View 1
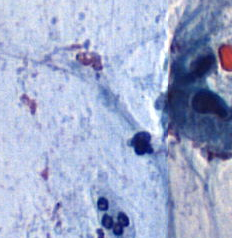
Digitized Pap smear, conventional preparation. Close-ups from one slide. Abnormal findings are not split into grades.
Screening result: unsuitable for assessment
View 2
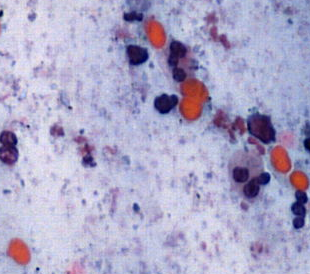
Screening result: unsuitable for assessment
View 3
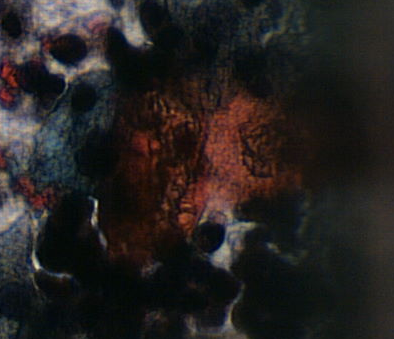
Screening result: unsuitable for assessment
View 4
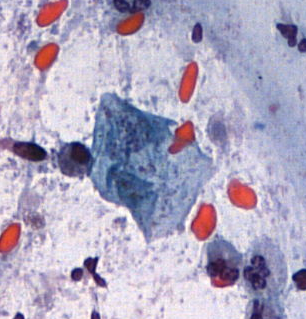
Screening result: unsuitable for assessment
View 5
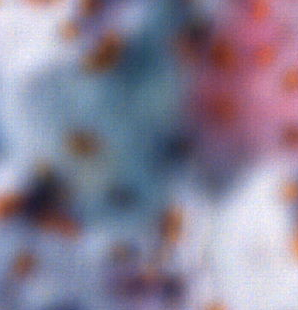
Screening result: unsuitable for assessment
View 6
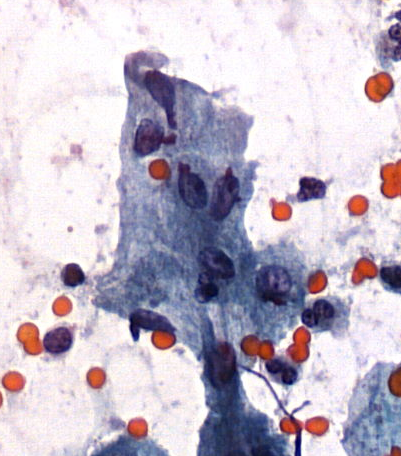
Screening result: normal cells (NILM)